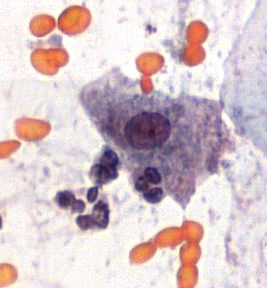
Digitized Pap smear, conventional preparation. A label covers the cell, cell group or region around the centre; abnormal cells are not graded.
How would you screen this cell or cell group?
Abnormal epithelial cells.